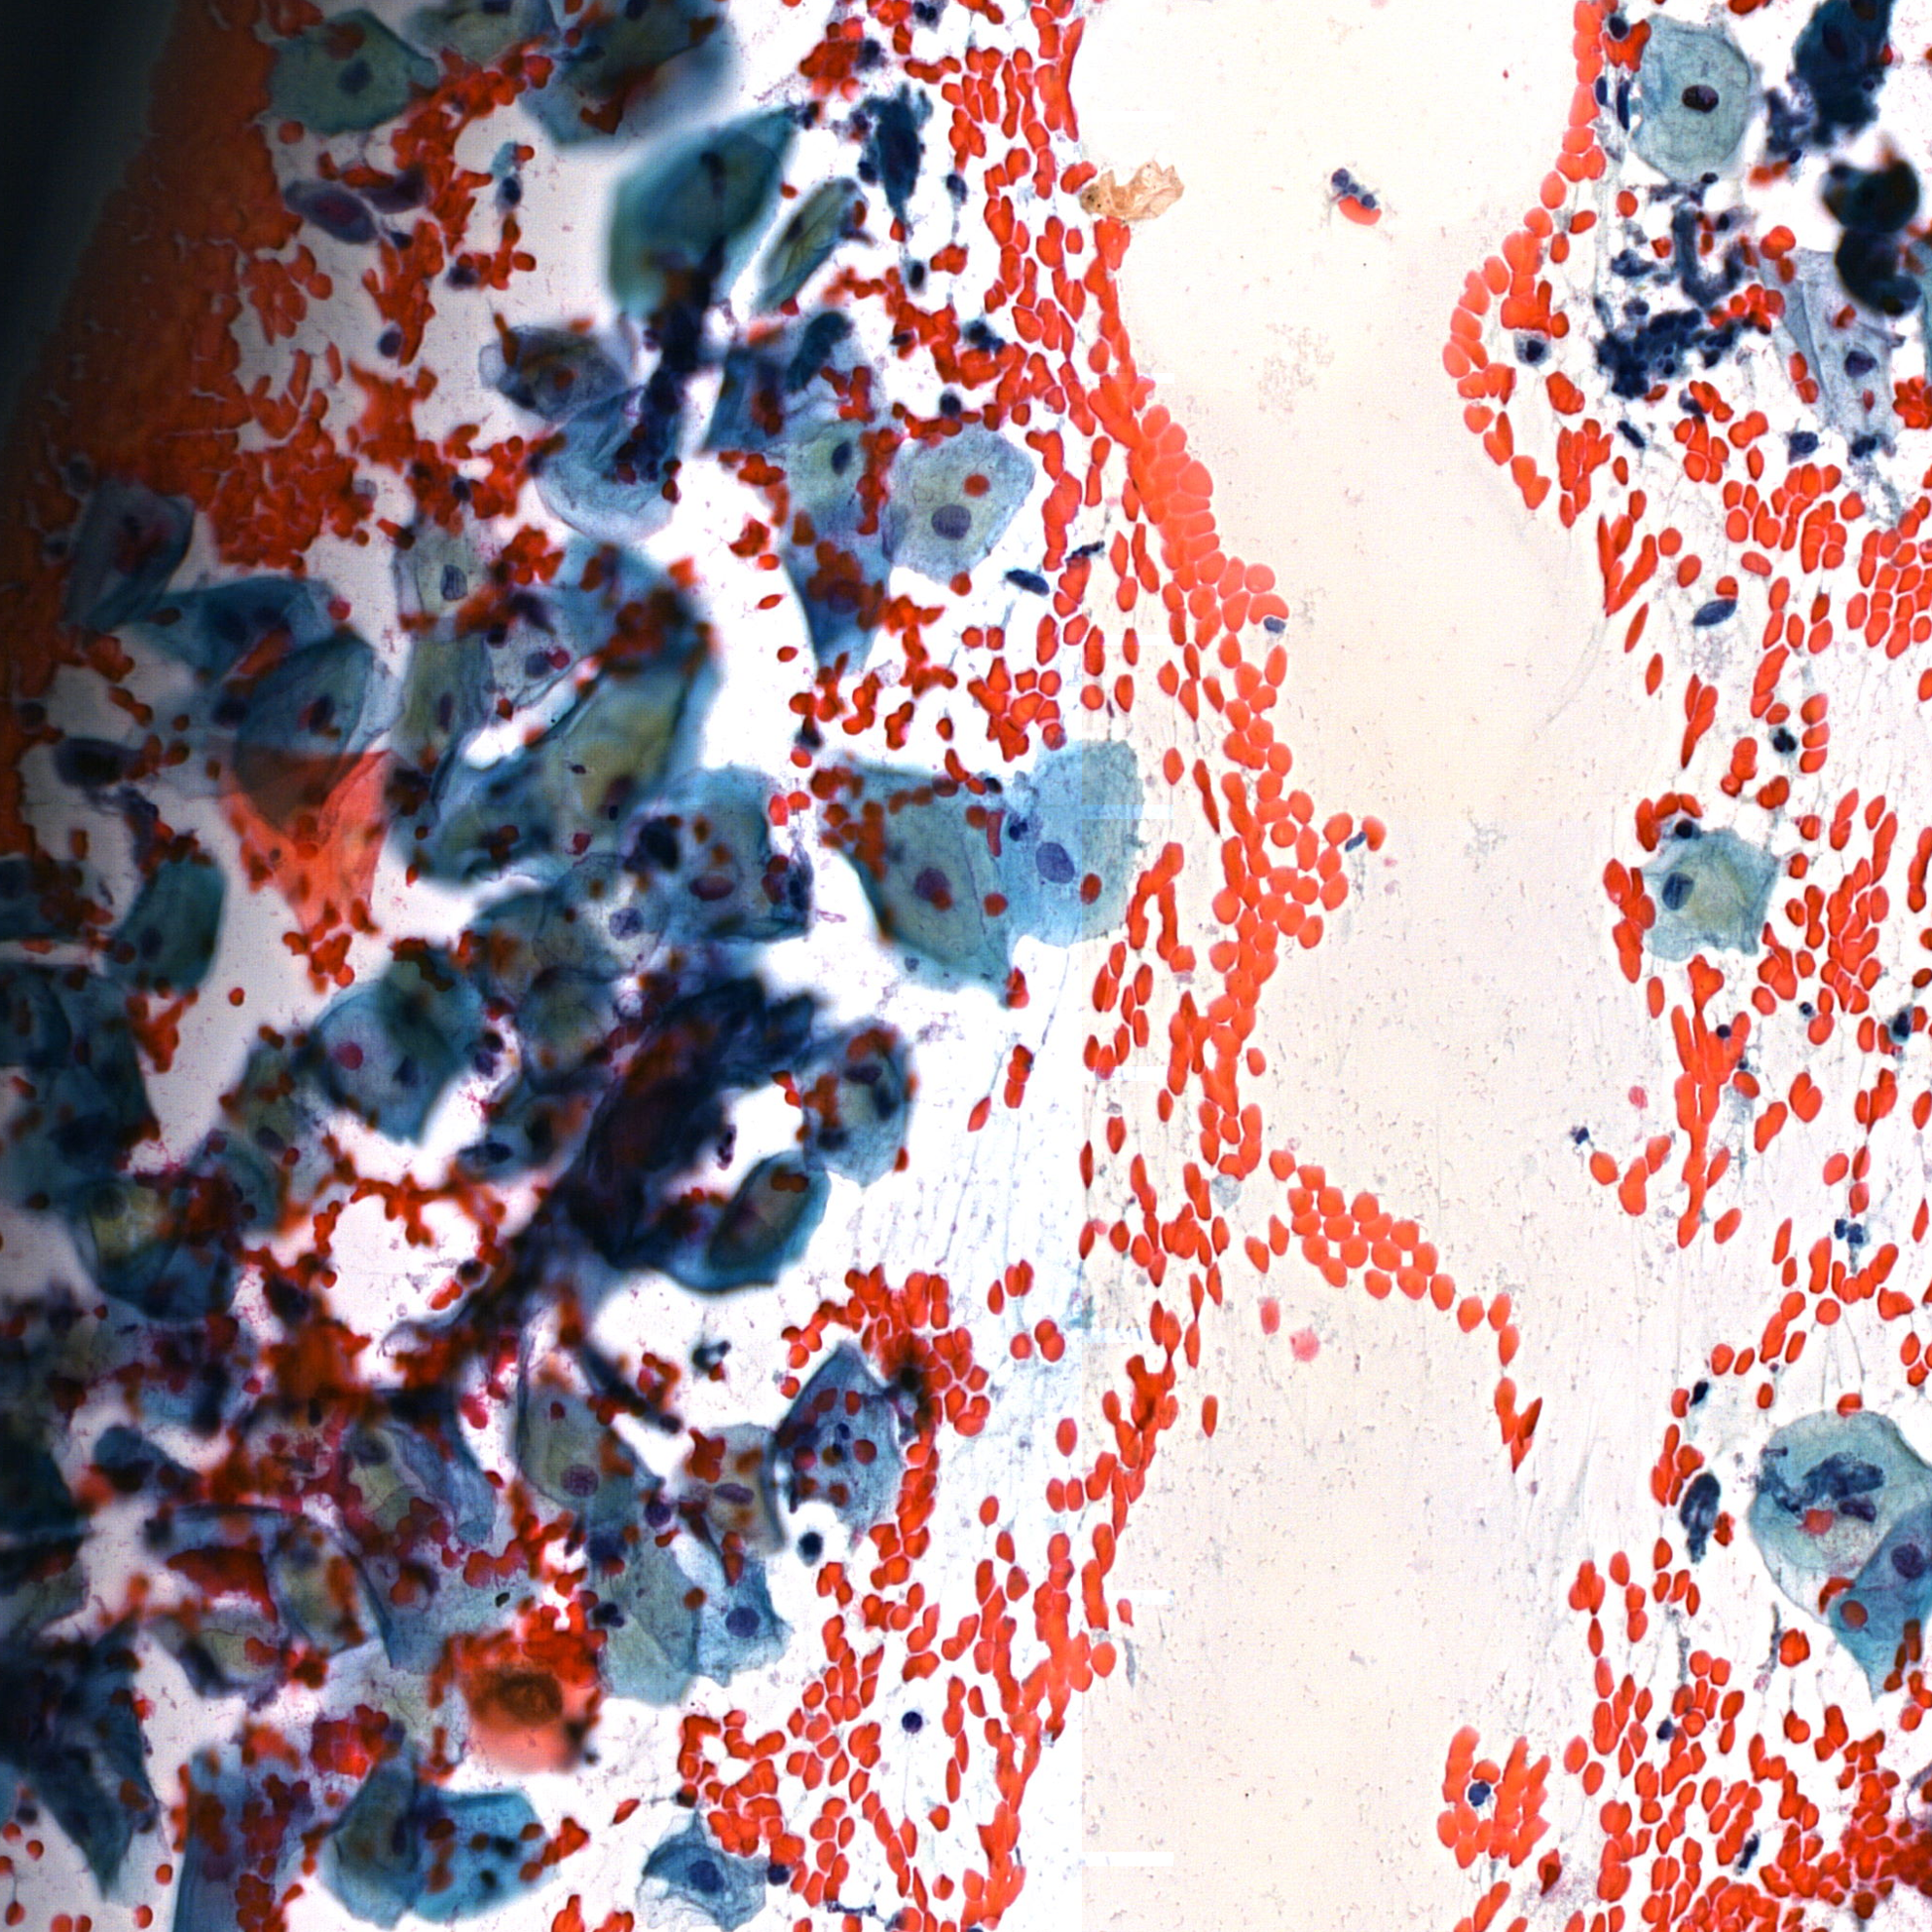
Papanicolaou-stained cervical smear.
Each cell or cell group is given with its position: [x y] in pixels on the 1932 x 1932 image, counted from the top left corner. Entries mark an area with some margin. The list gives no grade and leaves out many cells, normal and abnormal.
- [1724 108]: normal cells (NILM)
- [1720 888]: normal cells (NILM)
- [166 932]: normal cells (NILM)
- [62 1121]: normal cells (NILM)
- [553 1432]: normal cells (NILM)
- [497 1511]: normal cells (NILM)
- [1822 1551]: normal cells (NILM)